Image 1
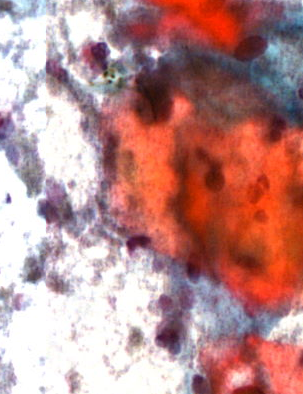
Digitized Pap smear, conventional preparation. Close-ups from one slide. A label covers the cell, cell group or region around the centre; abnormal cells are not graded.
Screening result: not interpretable
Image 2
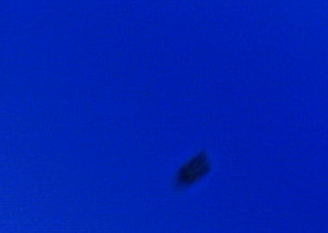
Screening result: not interpretable
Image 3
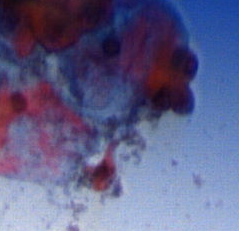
Screening result: not interpretable
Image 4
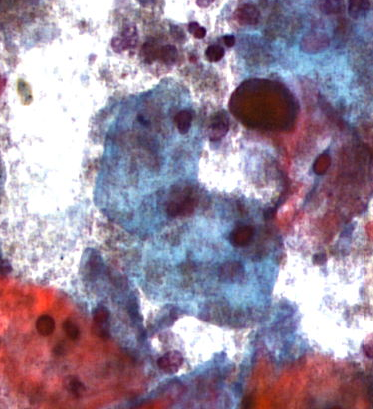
Screening result: not interpretable